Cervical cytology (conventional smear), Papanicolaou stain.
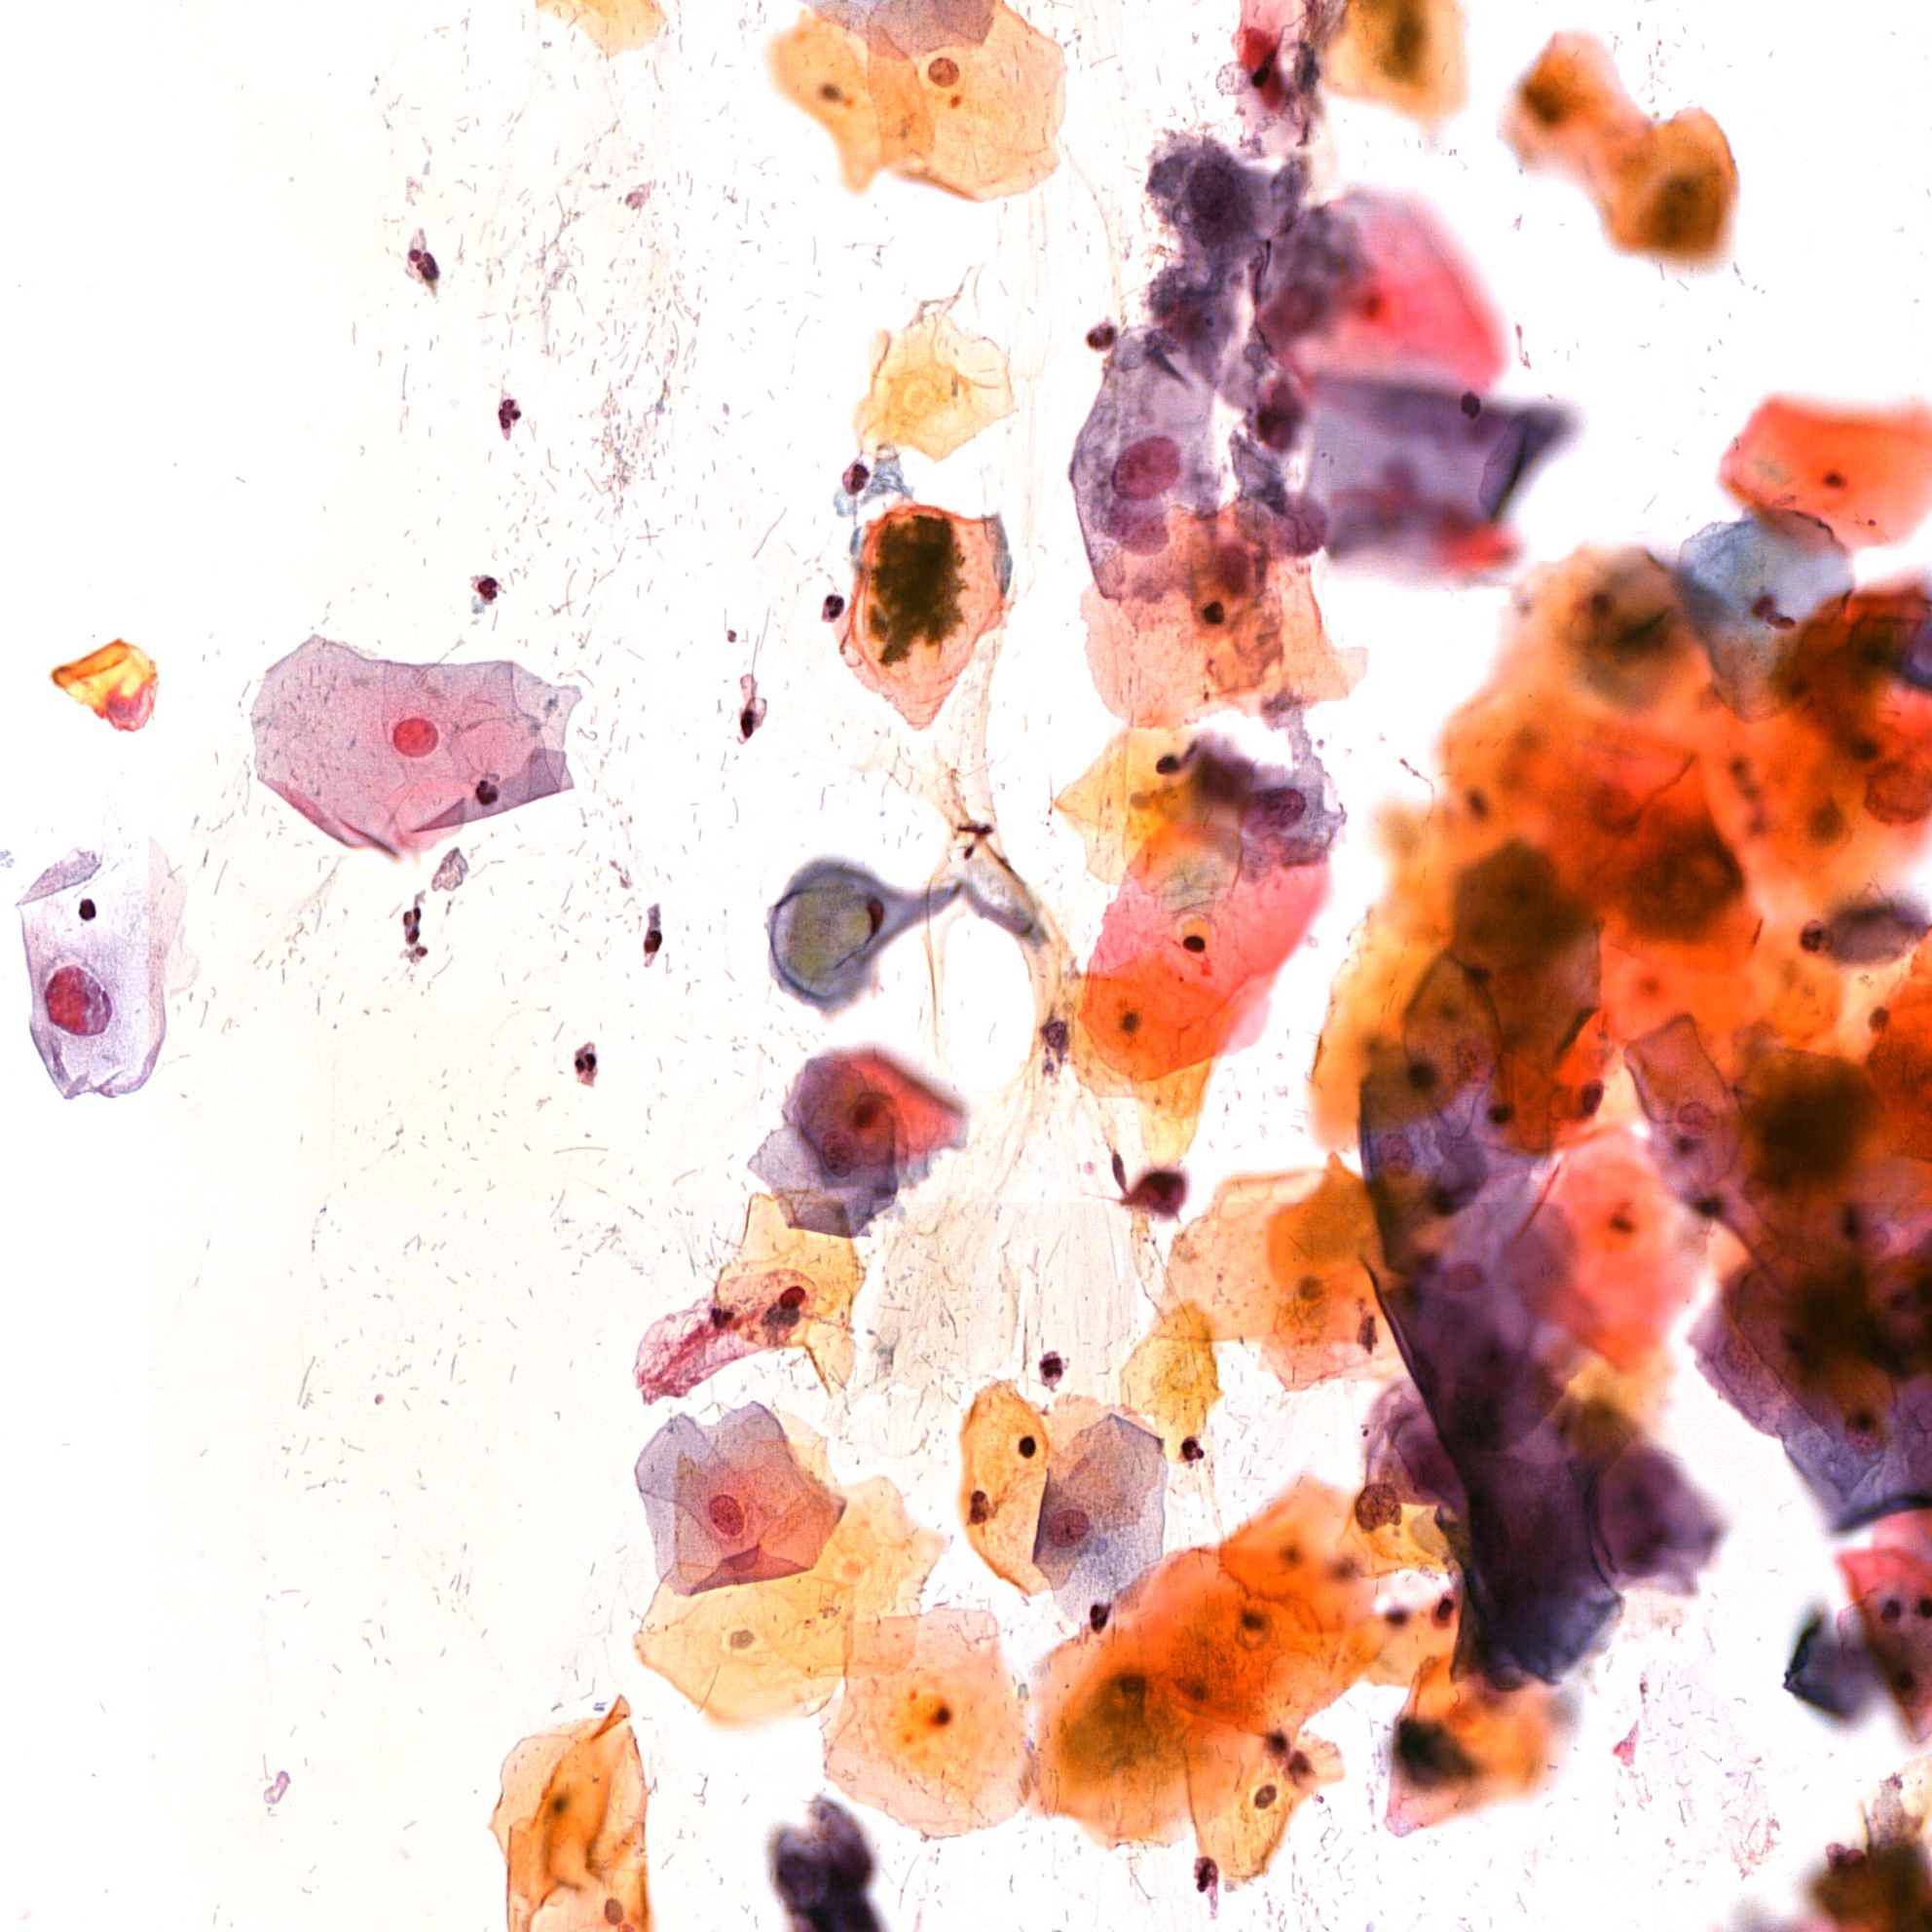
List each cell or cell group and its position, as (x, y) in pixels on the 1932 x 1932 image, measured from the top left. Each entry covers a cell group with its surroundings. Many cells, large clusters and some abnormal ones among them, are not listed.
- (931, 17): normal, NILM
- (412, 748): normal, NILM
- (845, 935): normal, NILM
- (721, 1502): normal, NILM